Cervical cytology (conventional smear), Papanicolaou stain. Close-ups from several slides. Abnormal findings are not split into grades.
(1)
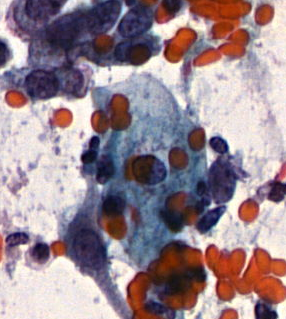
Seen here: normal cells (NILM).
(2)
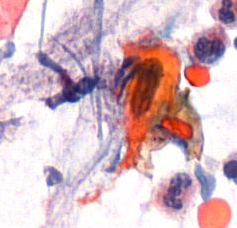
Seen here: abnormal cells (epithelial cell abnormality).
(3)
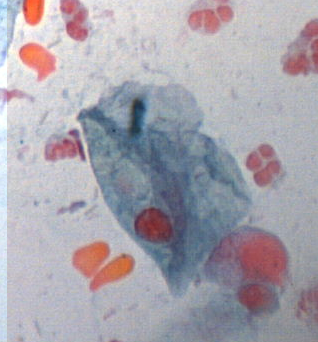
Normal cells (NILM).
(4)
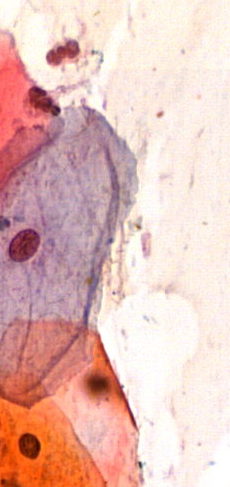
Seen here: normal cells (NILM).
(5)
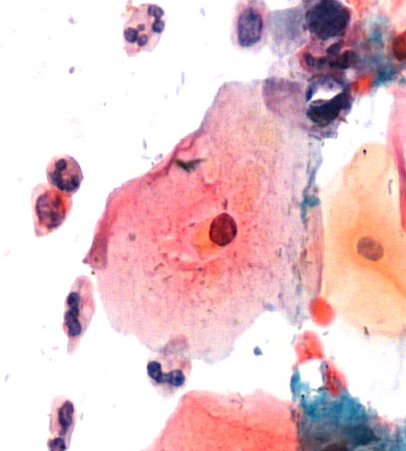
Normal cells (NILM).
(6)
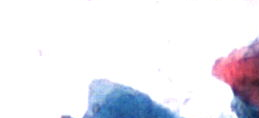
Not interpretable.
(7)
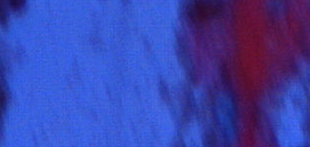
Classified as not interpretable.
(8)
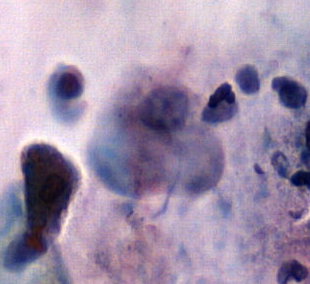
Normal cells (NILM).